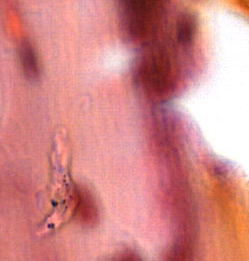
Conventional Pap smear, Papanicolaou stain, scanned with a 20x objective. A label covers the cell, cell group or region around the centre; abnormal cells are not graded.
Seen here: unsuitable for assessment.